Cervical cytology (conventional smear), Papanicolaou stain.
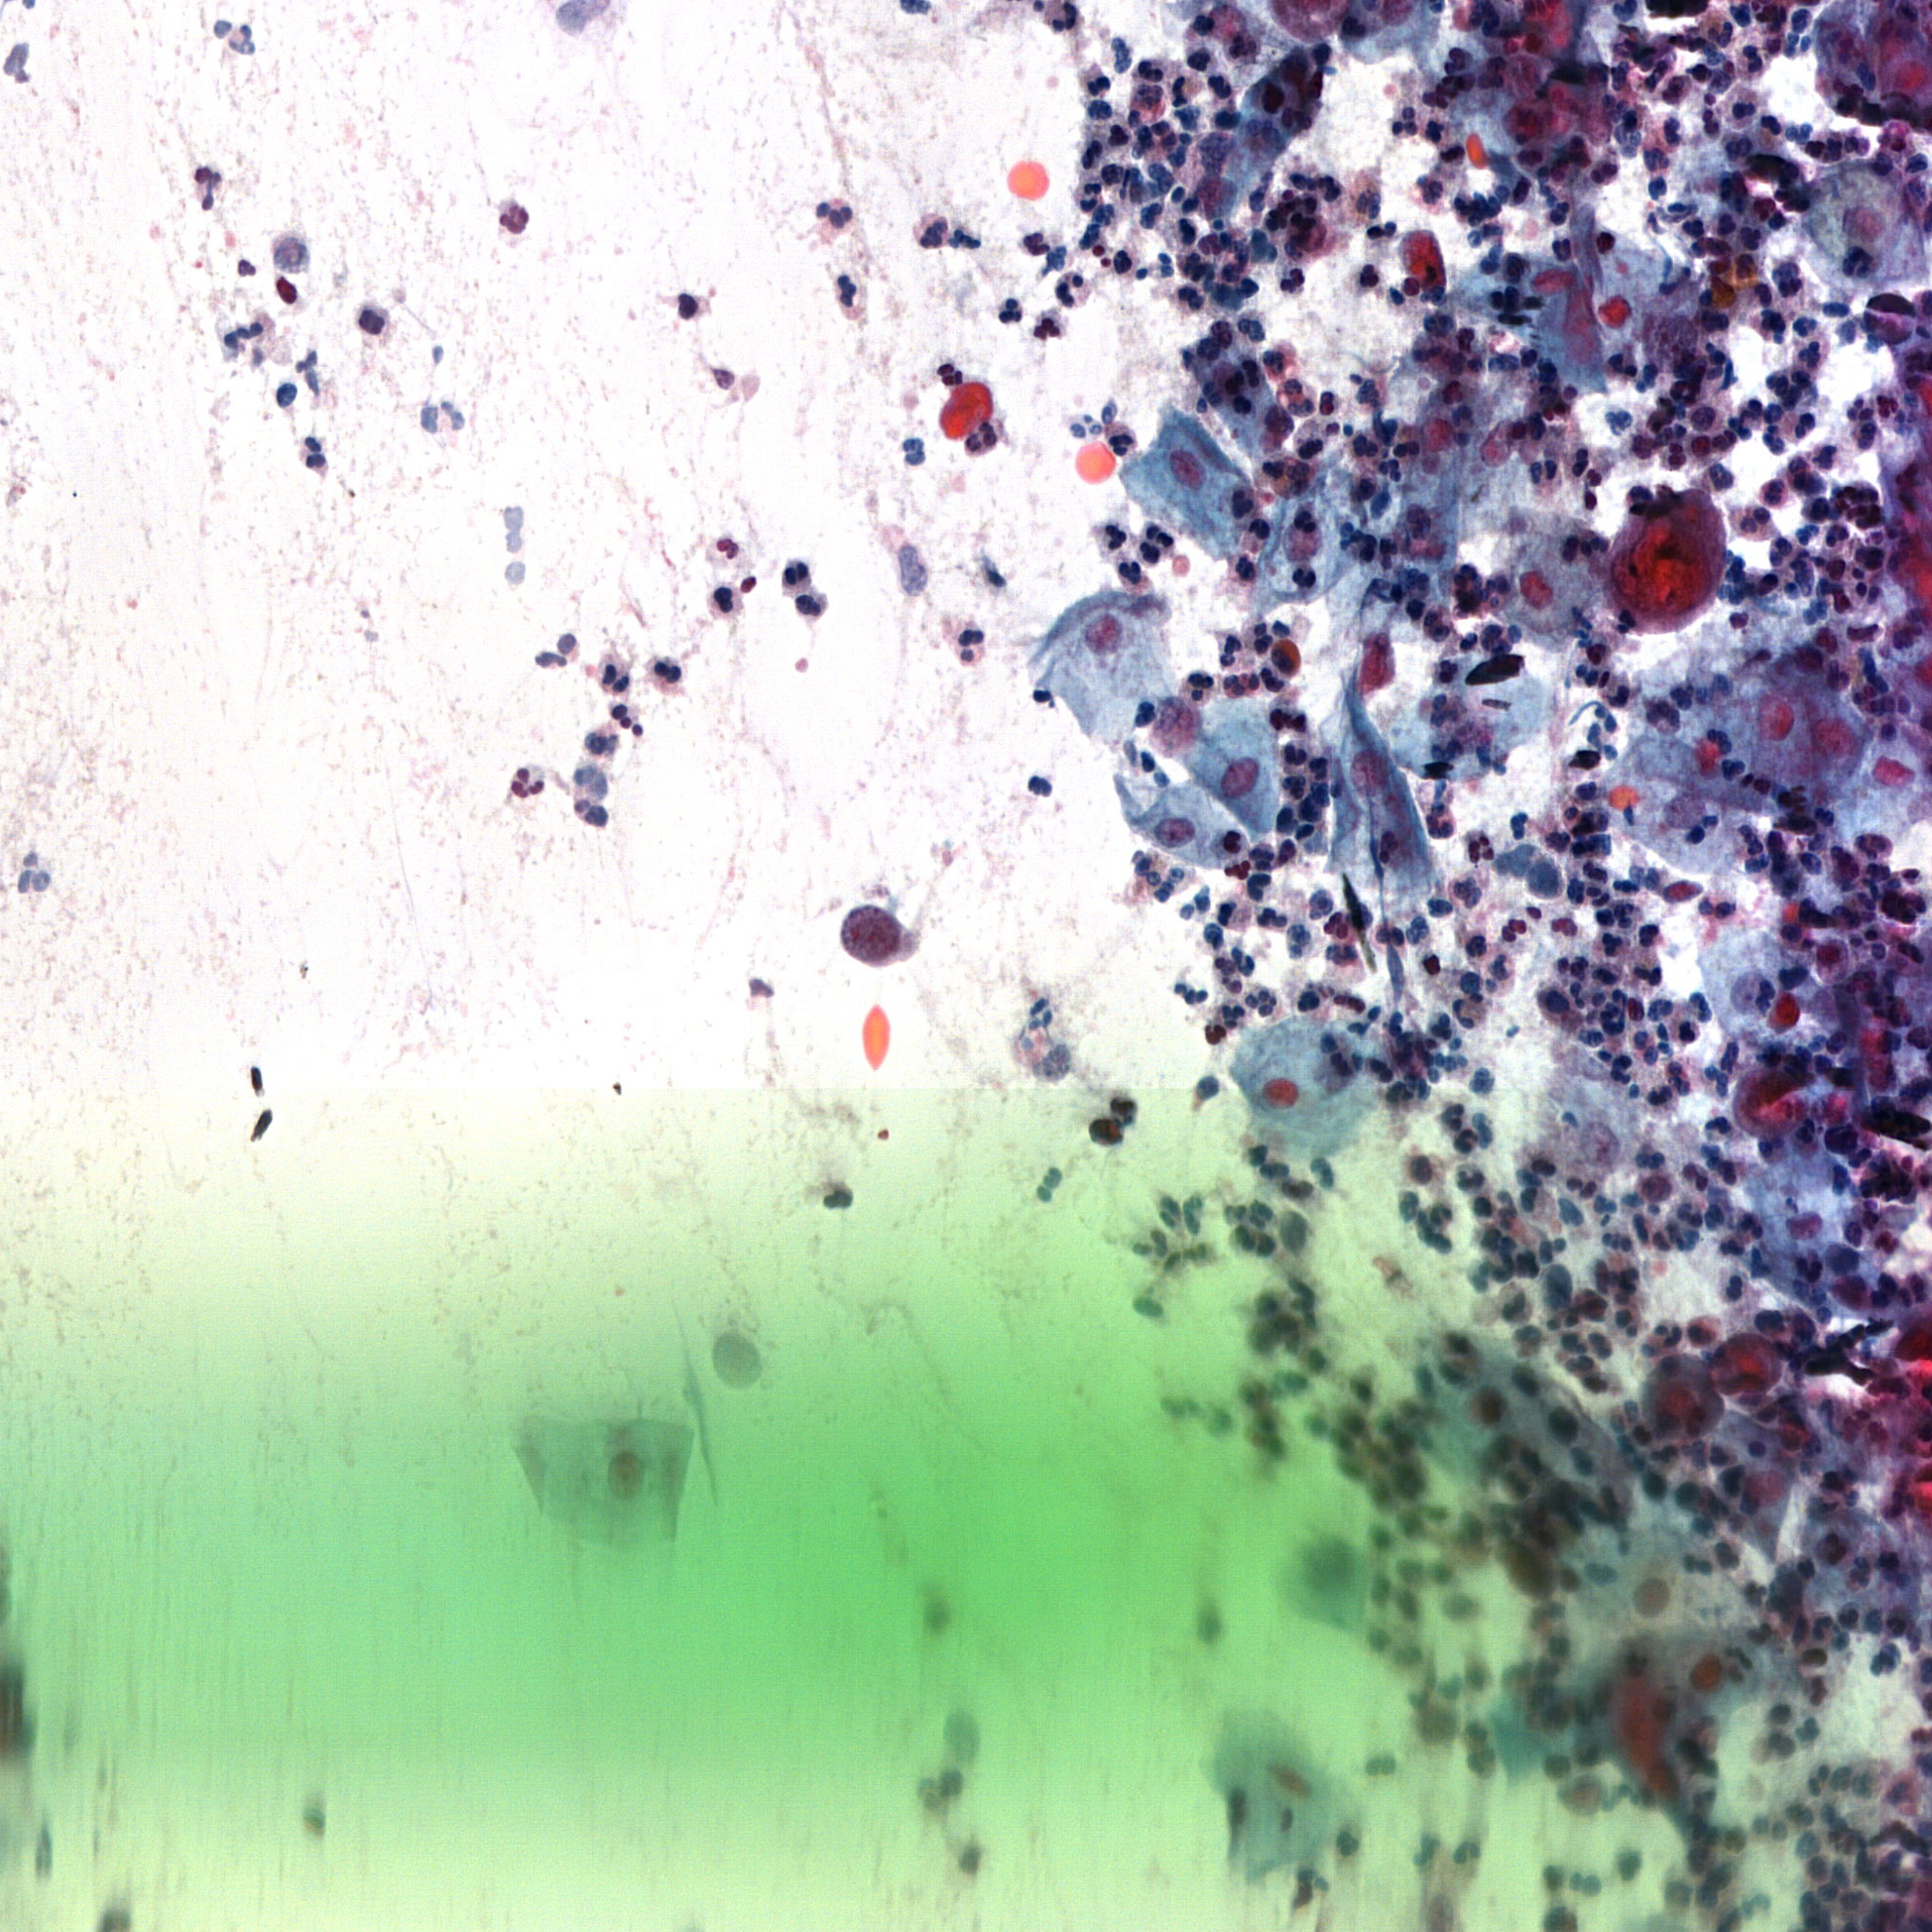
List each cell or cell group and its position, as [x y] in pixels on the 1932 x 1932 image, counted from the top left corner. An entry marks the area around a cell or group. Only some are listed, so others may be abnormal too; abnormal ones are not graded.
1. Not interpretable: [1407 11]
2. Epithelial cell abnormality: [1481 65]
3. Not interpretable: [1245 118]
4. Normal cells (NILM): [1613 315]
5. Normal cells (NILM): [1205 494]
6. Normal cells (NILM): [1401 549]
7. Normal cells (NILM): [1100 664]
8. Normal cells (NILM): [1307 1093]